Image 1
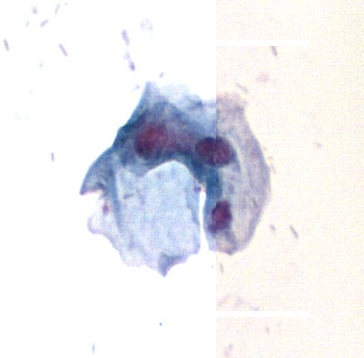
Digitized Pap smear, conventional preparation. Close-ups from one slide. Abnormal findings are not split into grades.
Normal cells (NILM).
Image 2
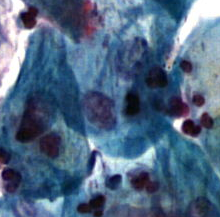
Interpretation: abnormal epithelial cells.
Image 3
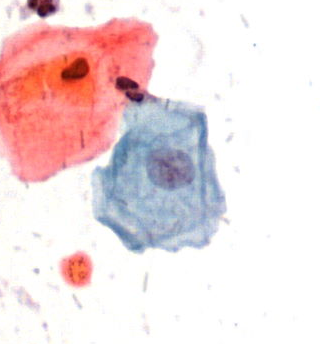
Normal cells (NILM).